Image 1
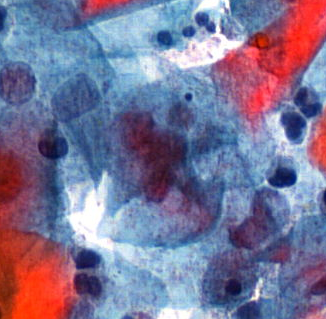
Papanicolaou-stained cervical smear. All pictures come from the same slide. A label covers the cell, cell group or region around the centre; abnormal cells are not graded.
{"screening_result": "abnormal cells (epithelial cell abnormality)"}
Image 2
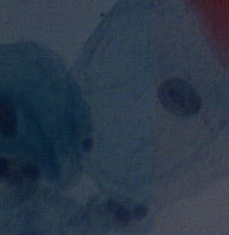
{"screening_result": "not interpretable"}
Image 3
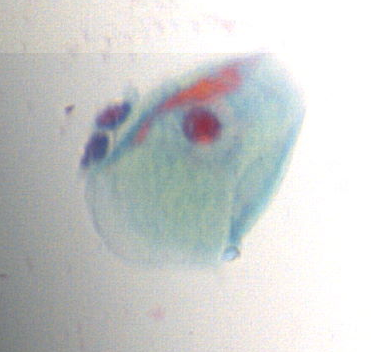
{"screening_result": "normal cells (NILM)"}
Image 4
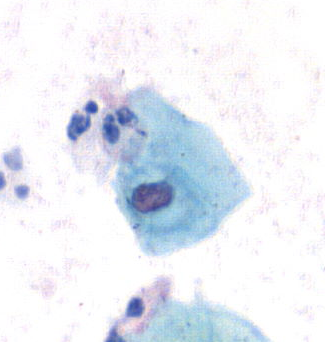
{"screening_result": "normal cells (NILM)"}